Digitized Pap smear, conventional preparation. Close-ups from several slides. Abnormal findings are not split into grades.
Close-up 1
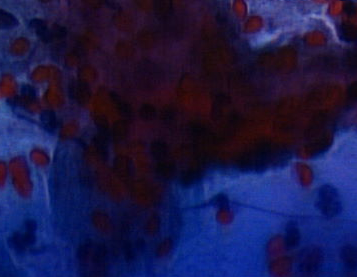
Read as not suitable for evaluation.
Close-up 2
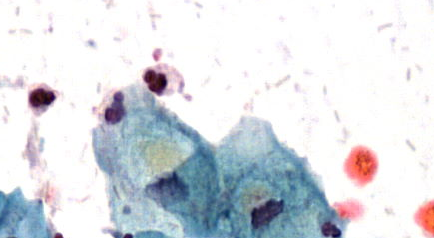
Normal cells (NILM).
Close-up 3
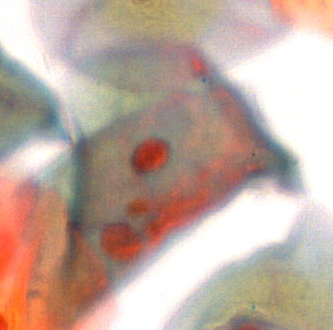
Read as normal cells (NILM).
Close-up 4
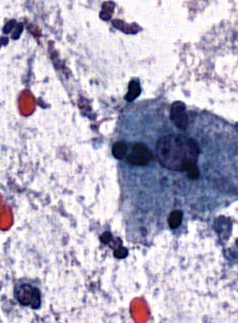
Normal cells (NILM).